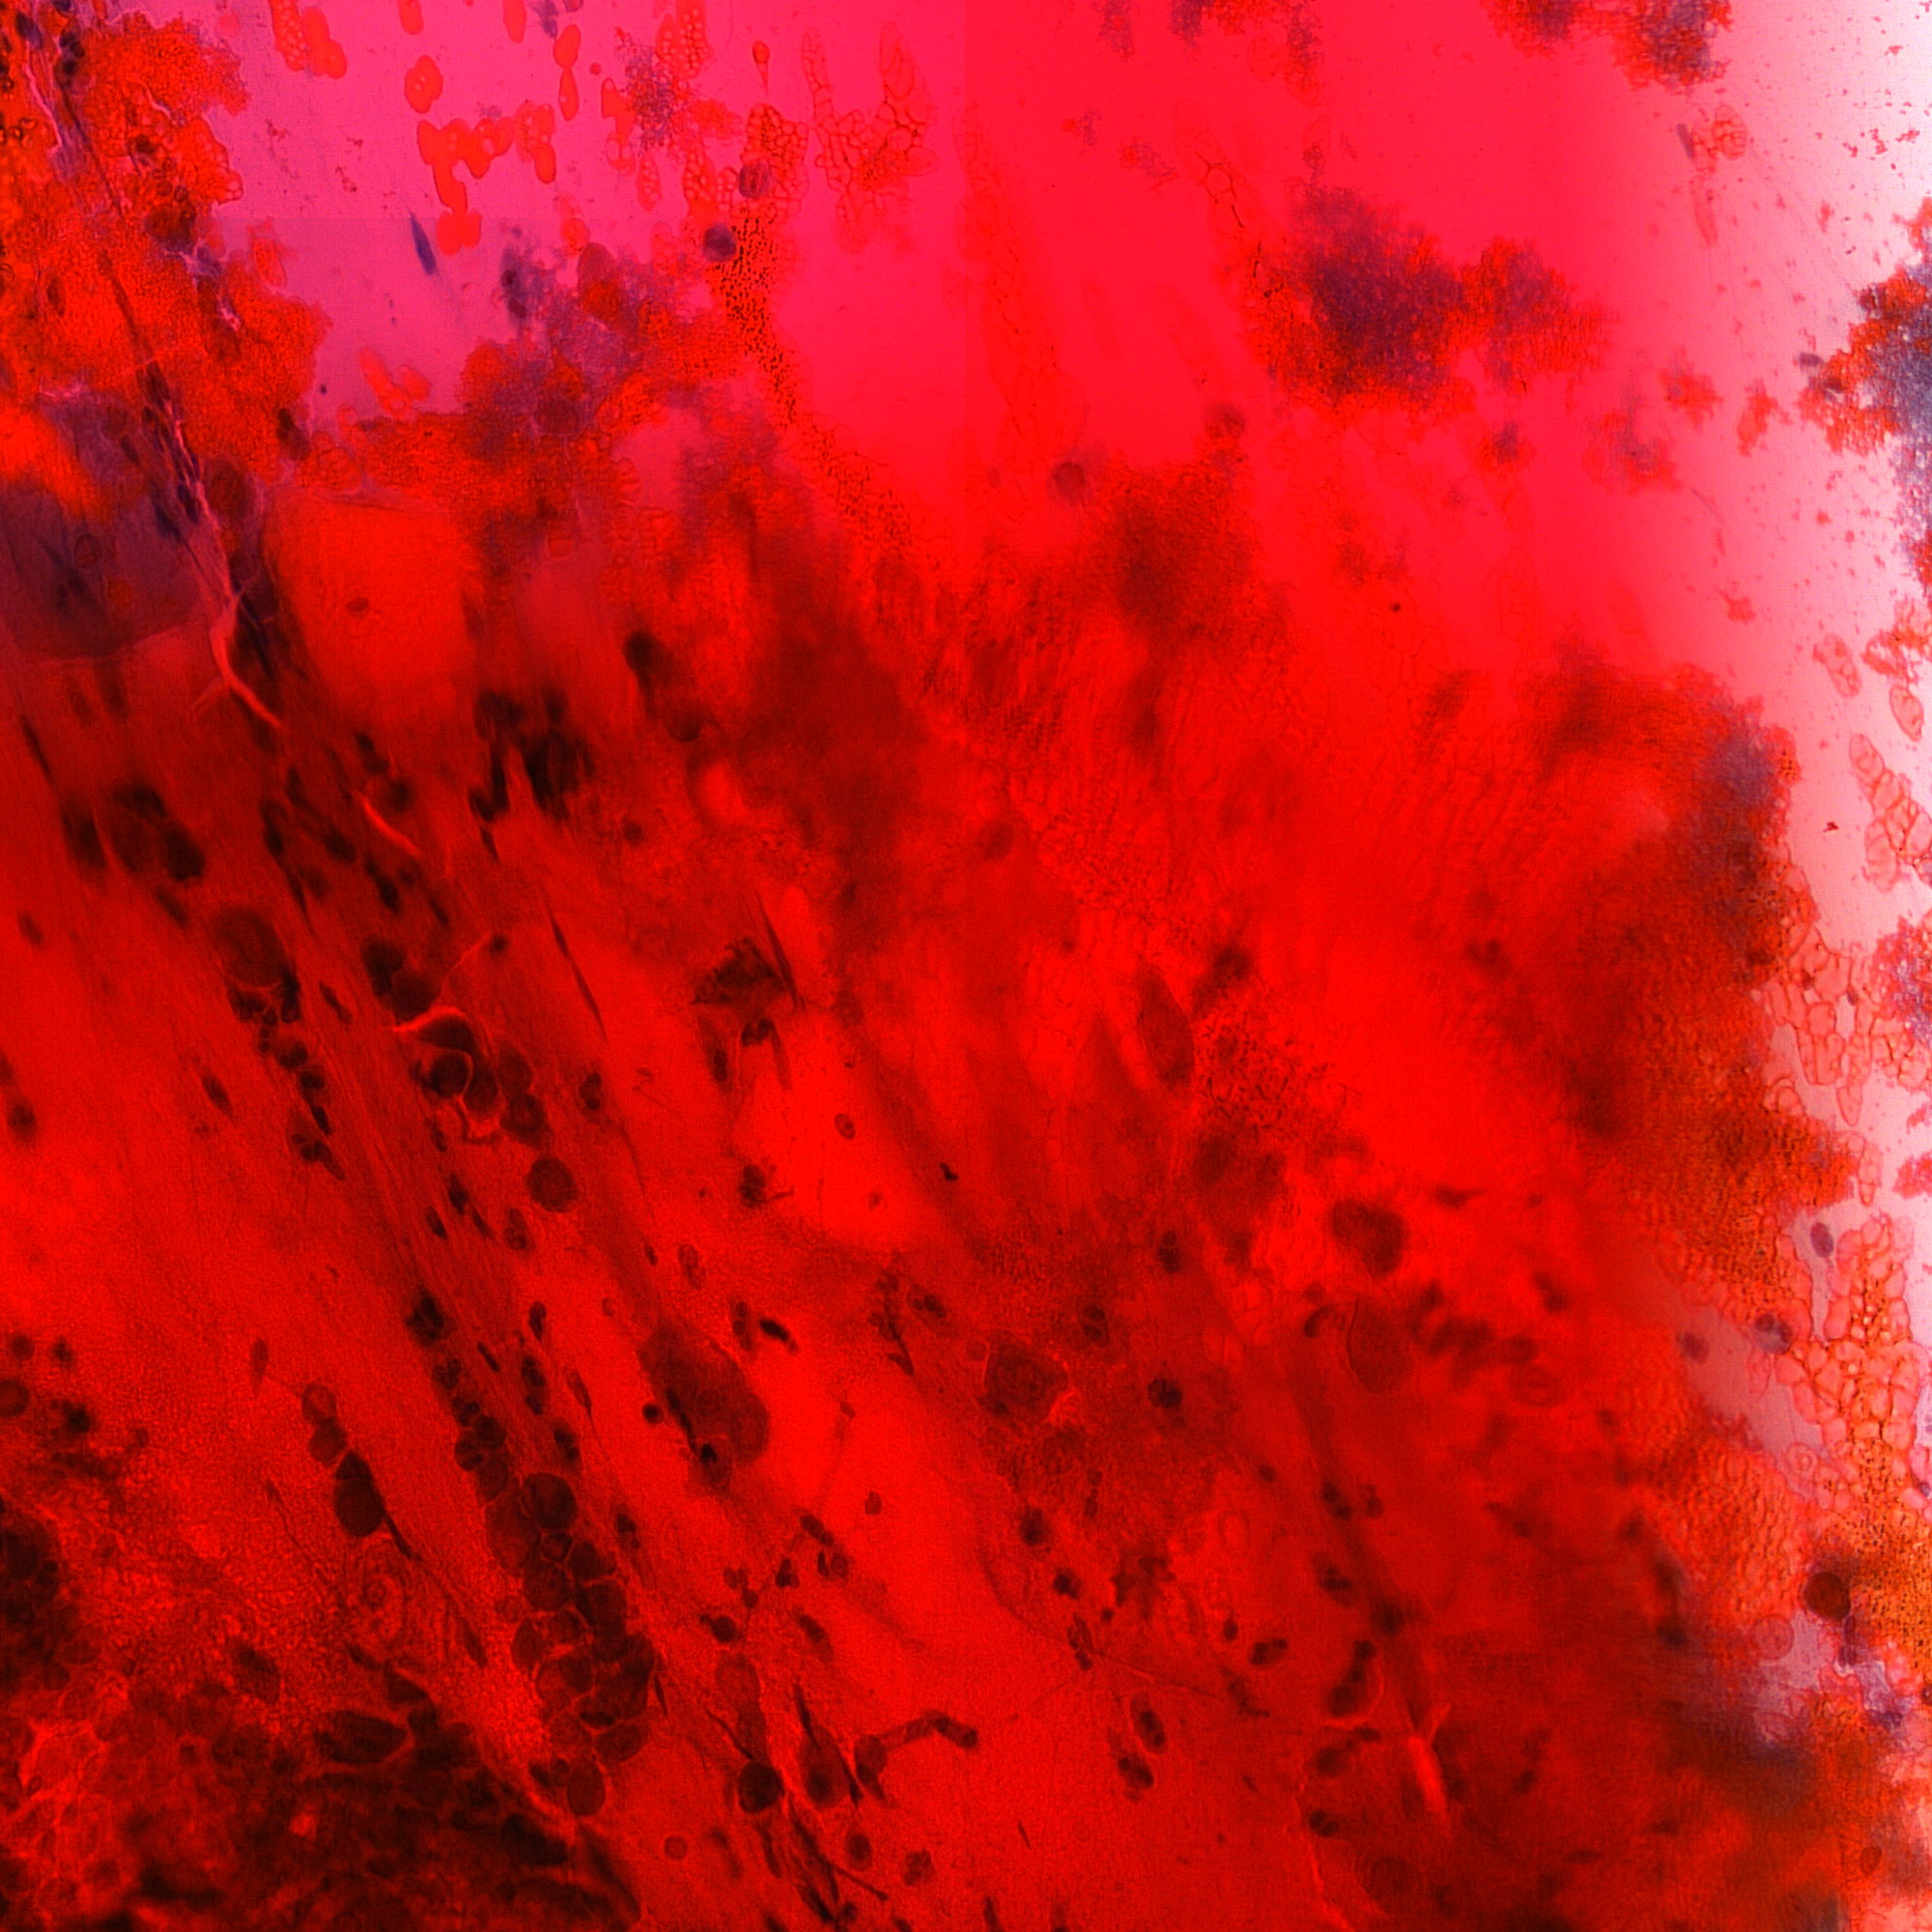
Conventional Pap smear, Papanicolaou stain, scanned with a 20x objective.
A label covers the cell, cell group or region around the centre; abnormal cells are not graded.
Screening result: not interpretable